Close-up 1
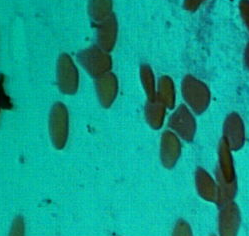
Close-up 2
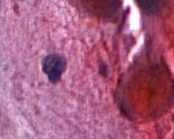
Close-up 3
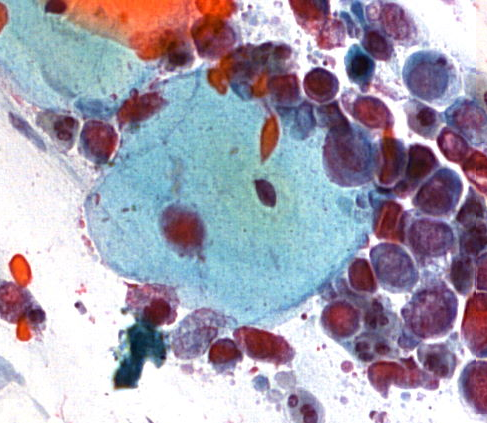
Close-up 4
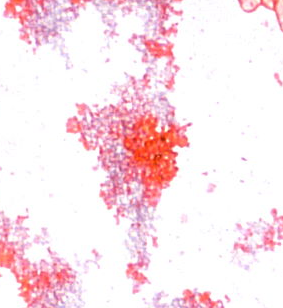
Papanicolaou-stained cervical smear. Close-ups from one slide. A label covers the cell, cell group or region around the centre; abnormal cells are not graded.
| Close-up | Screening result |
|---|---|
| 1 | unsuitable for assessment |
| 2 | unsuitable for assessment |
| 3 | abnormal epithelial cells |
| 4 | unsuitable for assessment |